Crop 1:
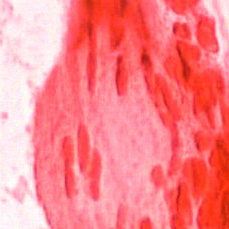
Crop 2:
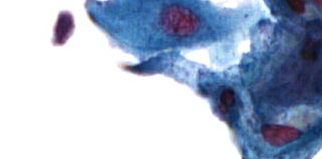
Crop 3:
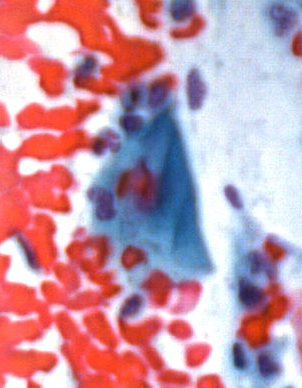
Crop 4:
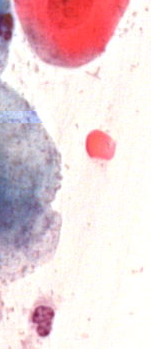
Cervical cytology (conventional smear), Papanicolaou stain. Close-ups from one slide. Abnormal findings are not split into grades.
Crop 1: unsuitable for assessment
Crop 2: unsuitable for assessment
Crop 3: unsuitable for assessment
Crop 4: unsuitable for assessment